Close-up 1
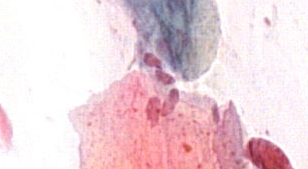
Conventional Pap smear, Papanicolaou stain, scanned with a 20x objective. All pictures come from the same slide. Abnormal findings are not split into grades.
Classified as not interpretable.
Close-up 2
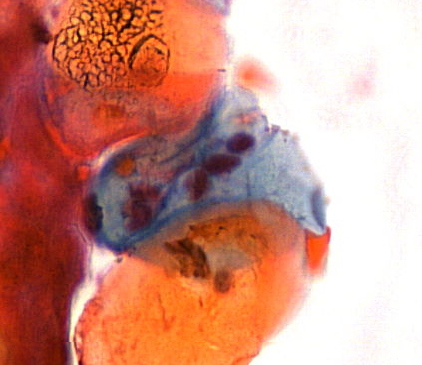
Interpretation: no epithelial abnormality (NILM).
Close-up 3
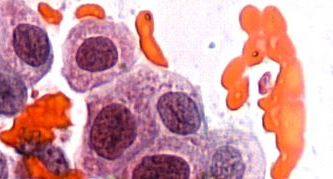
Seen here: abnormal epithelial cells.
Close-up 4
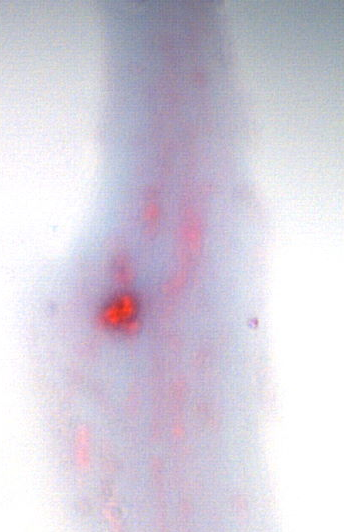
Read as not interpretable.
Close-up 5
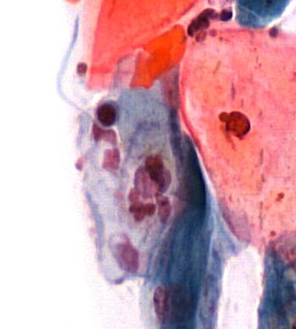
Interpretation: no epithelial abnormality (NILM).
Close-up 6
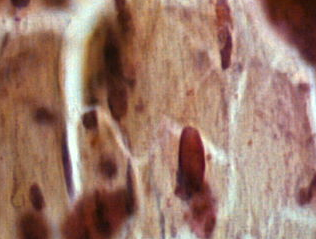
Classified as not interpretable.